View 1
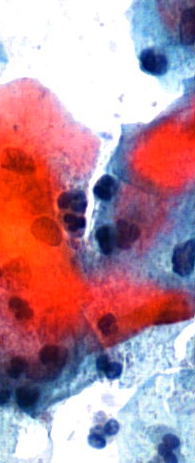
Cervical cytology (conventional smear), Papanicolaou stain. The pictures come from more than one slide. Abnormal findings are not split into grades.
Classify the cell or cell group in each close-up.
Classified as no epithelial abnormality (NILM).
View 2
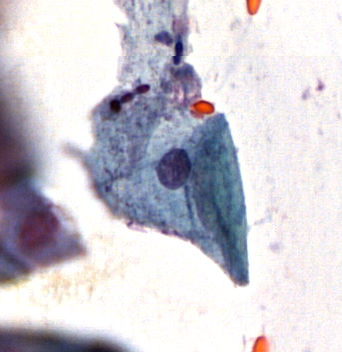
Interpretation: no epithelial abnormality (NILM).
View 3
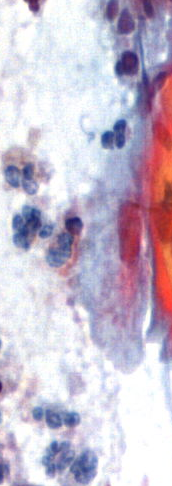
Not suitable for evaluation.
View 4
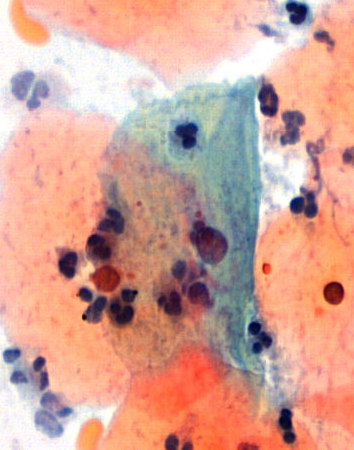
Seen here: no epithelial abnormality (NILM).